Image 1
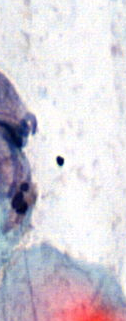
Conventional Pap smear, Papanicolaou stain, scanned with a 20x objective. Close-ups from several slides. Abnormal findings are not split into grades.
{"screening_result": "not interpretable"}
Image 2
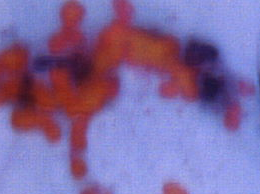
{"screening_result": "not interpretable"}
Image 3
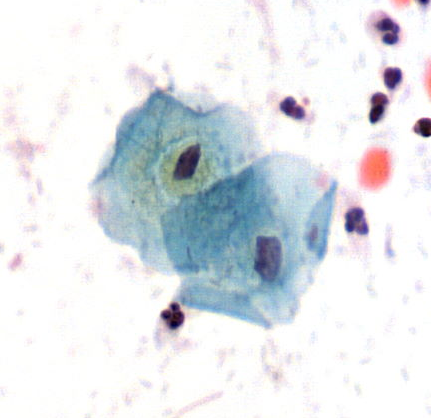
{"screening_result": "normal cells (NILM)"}
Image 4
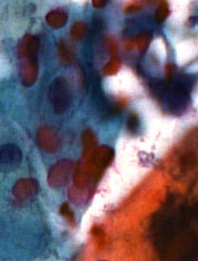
{"screening_result": "normal cells (NILM)"}
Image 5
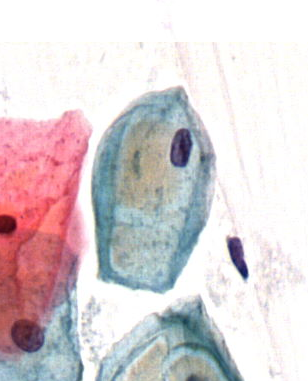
{"screening_result": "normal cells (NILM)"}
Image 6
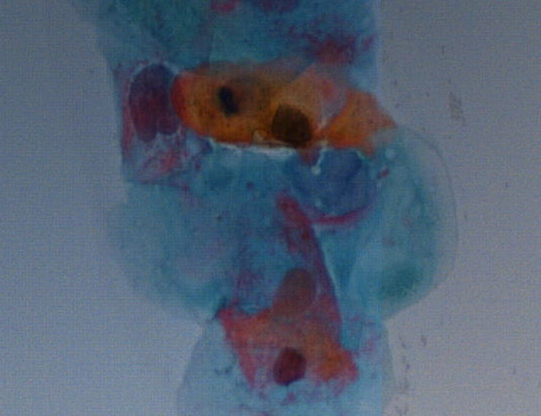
{"screening_result": "abnormal cells (epithelial cell abnormality)"}